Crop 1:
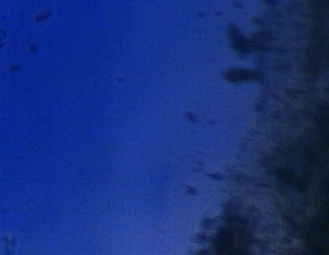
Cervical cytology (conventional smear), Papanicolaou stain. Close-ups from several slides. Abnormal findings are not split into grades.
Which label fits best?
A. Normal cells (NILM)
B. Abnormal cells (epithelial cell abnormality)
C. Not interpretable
C. Not interpretable
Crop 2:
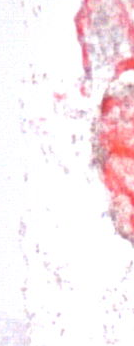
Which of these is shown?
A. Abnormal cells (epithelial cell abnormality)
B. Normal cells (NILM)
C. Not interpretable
C. Not interpretable